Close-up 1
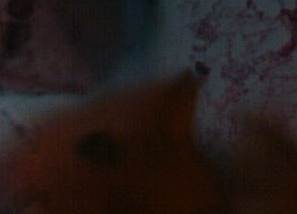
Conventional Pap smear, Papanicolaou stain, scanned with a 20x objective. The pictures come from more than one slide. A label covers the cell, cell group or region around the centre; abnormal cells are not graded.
{"screening_result": "not interpretable"}
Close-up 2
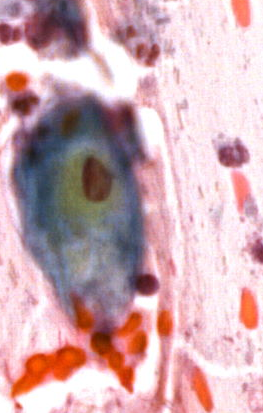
{"screening_result": "not interpretable"}